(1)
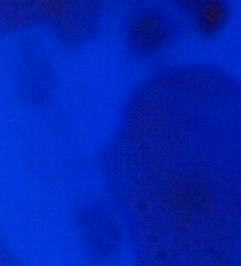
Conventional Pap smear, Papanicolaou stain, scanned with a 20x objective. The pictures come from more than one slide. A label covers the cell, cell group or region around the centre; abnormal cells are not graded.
Read as not suitable for evaluation.
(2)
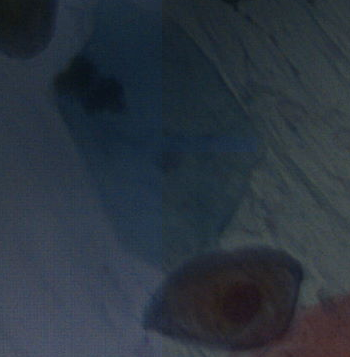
Not suitable for evaluation.
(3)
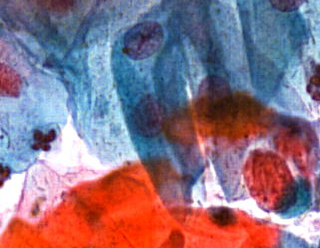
Classified as negative for intraepithelial lesion or malignancy (NILM).